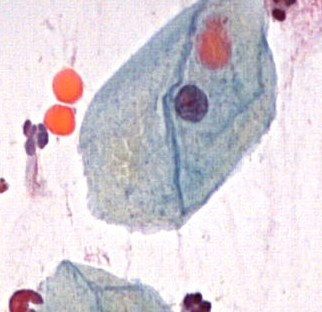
Cervical cytology (conventional smear), Papanicolaou stain.
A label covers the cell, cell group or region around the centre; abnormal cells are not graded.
{"screening_result": "normal cells (NILM)"}